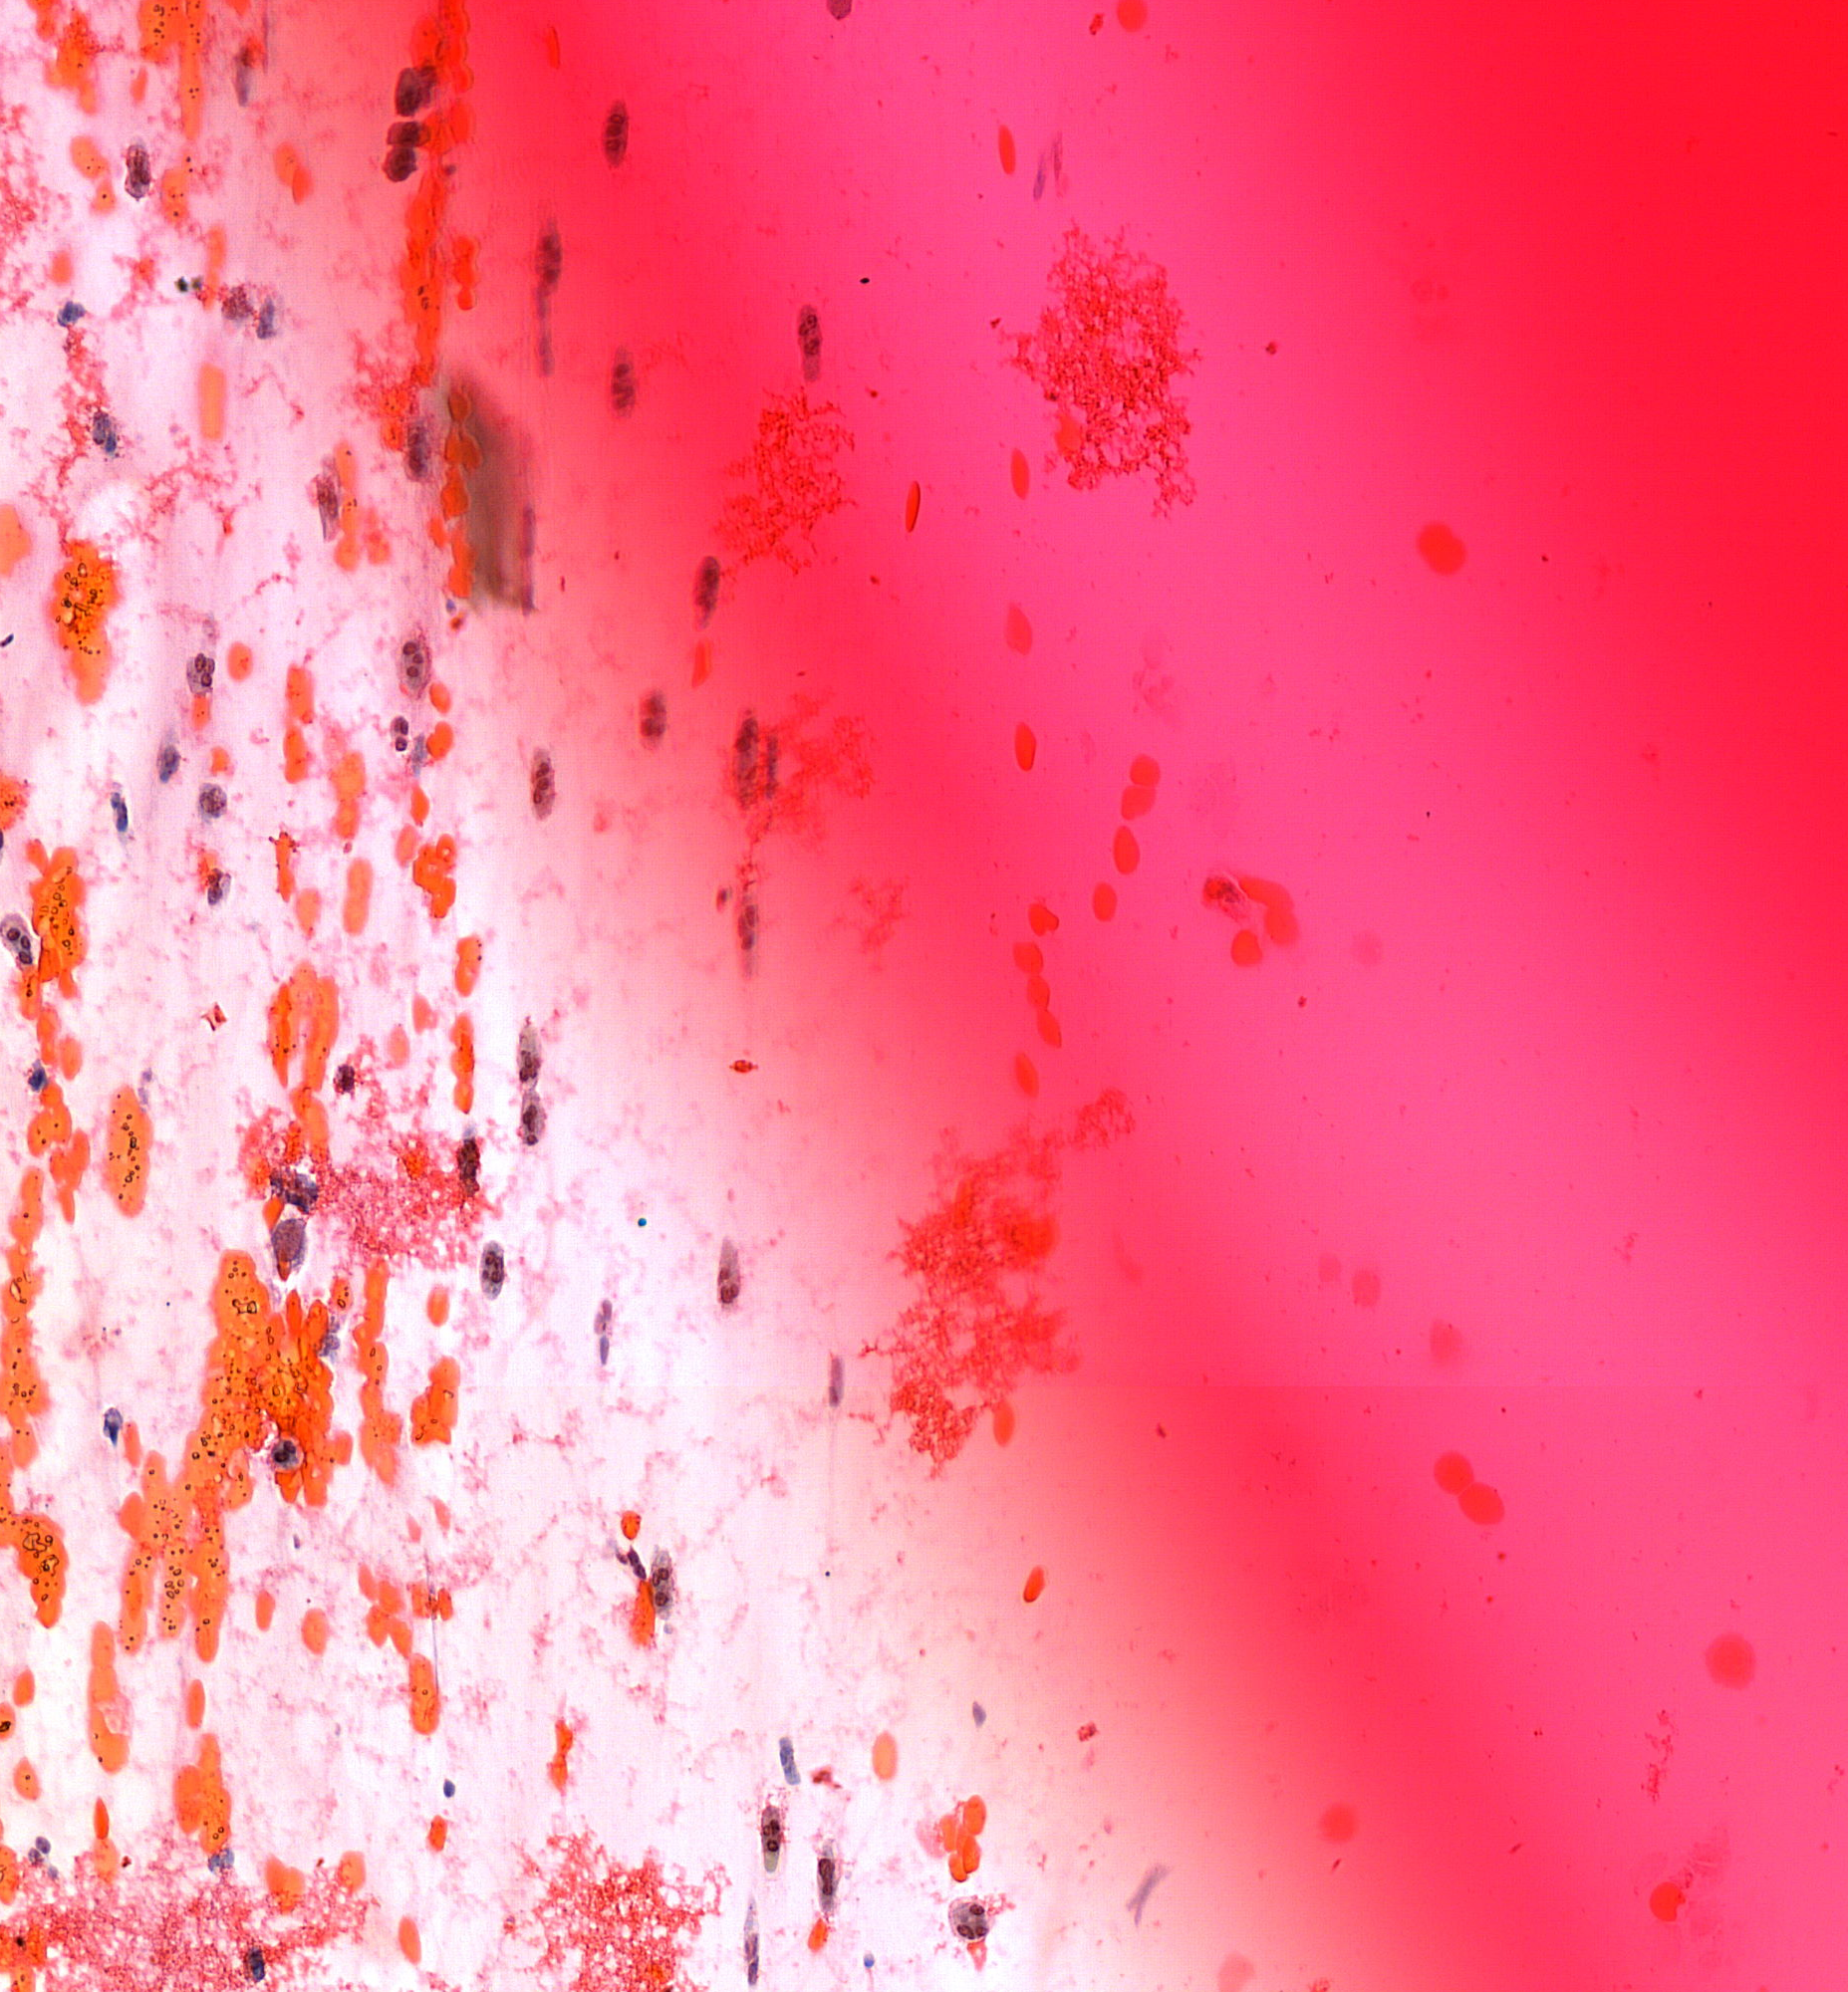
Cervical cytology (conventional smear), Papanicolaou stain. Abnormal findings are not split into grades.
Not suitable for evaluation.